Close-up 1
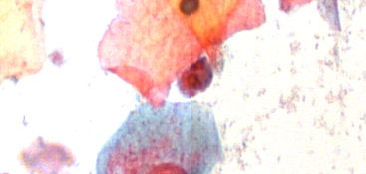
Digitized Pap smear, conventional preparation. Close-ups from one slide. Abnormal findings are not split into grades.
Screening result: not interpretable
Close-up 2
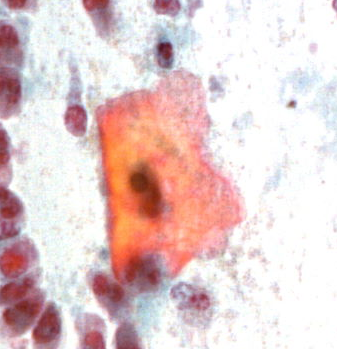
Screening result: not interpretable
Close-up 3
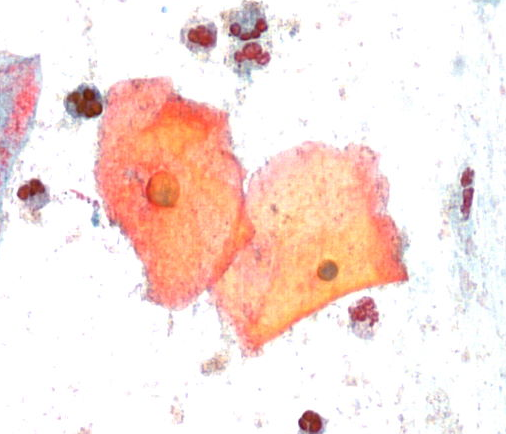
Screening result: normal, NILM
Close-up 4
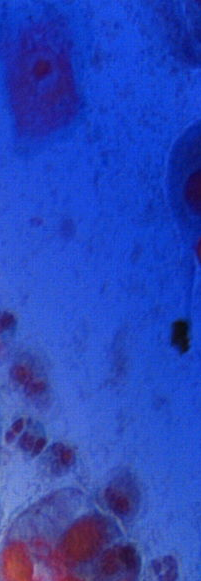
Screening result: not interpretable
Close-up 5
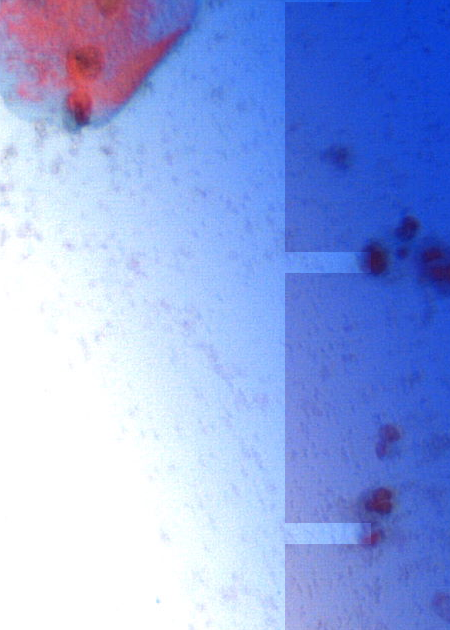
Screening result: not interpretable
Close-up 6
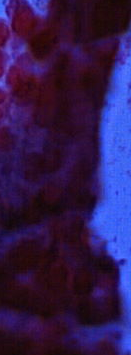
Screening result: not interpretable
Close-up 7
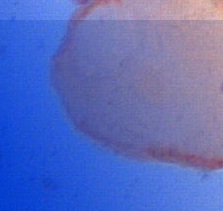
Screening result: not interpretable
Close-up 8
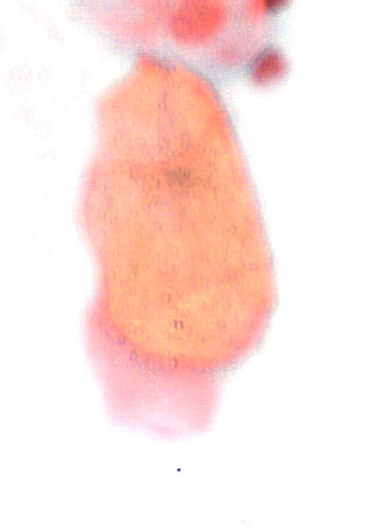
Screening result: not interpretable